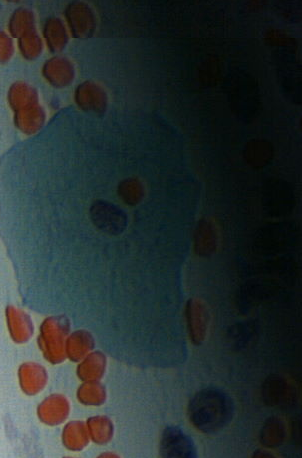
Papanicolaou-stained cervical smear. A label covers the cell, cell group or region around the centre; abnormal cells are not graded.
Read as normal, NILM.